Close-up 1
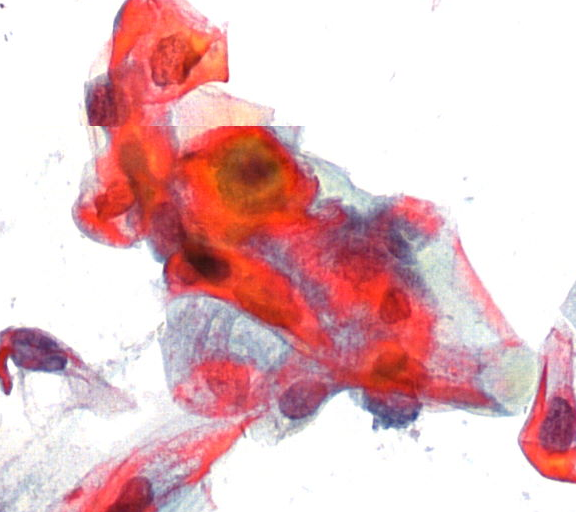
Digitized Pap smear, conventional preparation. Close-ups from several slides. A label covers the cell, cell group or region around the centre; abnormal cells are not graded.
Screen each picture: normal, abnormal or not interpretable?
Classified as abnormal epithelial cells.
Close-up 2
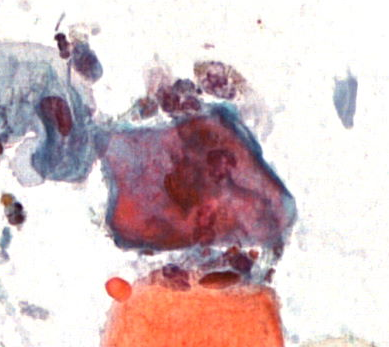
Read as negative for intraepithelial lesion or malignancy (NILM).
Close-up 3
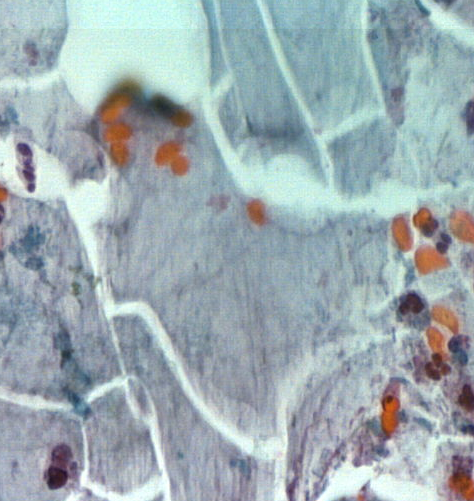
Classified as unsuitable for assessment.
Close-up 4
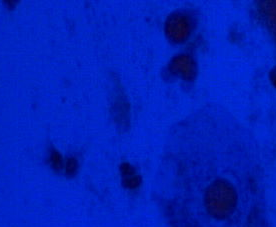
Unsuitable for assessment.